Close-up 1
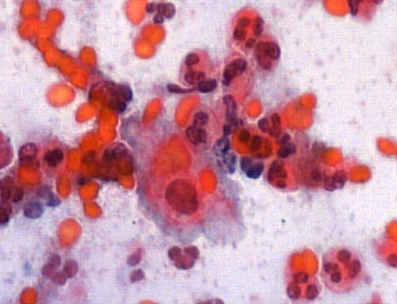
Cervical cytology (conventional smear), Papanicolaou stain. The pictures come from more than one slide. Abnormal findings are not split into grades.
Classified as not interpretable.
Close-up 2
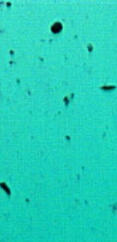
Seen here: not interpretable.